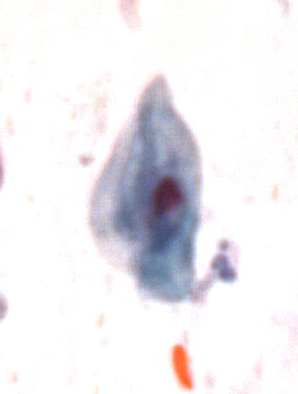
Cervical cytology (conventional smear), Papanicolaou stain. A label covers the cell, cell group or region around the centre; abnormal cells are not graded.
Screening result: unsuitable for assessment